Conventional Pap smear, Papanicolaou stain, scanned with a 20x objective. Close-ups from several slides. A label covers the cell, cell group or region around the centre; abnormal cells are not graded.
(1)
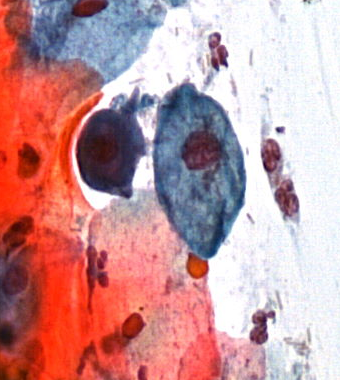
Classified as epithelial cell abnormality.
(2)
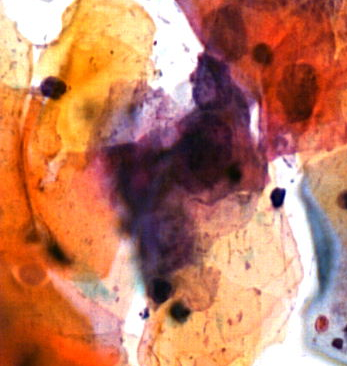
Interpretation: epithelial cell abnormality.
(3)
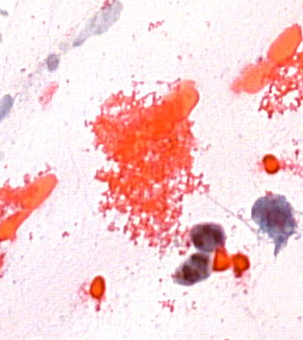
Read as unsuitable for assessment.
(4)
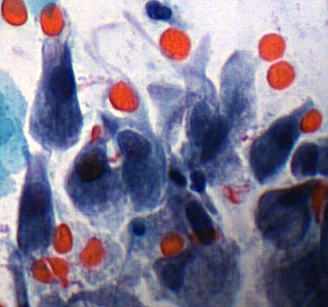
Seen here: epithelial cell abnormality.
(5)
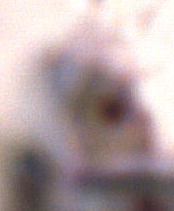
Seen here: unsuitable for assessment.